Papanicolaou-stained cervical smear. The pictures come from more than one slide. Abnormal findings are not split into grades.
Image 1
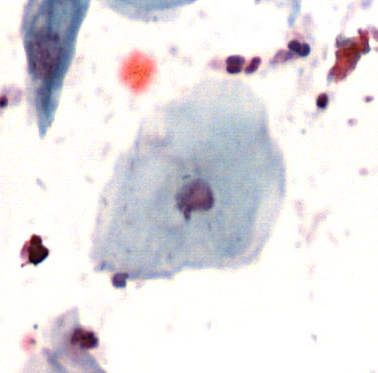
Seen here: normal cells (NILM).
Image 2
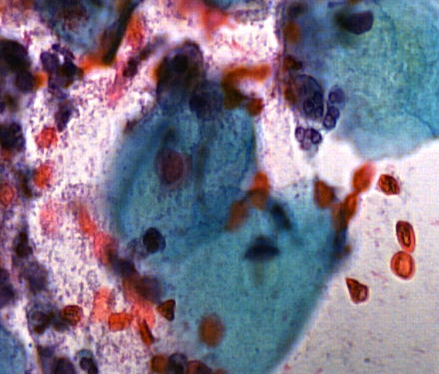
Read as normal cells (NILM).
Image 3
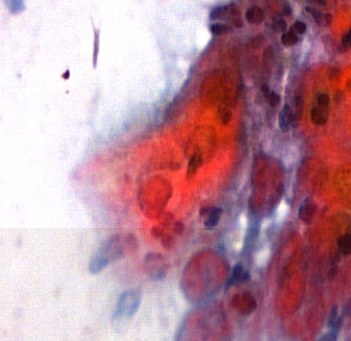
Classified as abnormal cells (epithelial cell abnormality).
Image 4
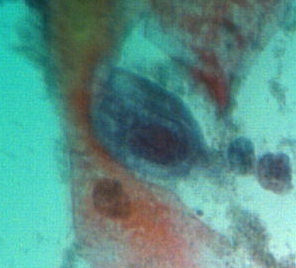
Interpretation: abnormal cells (epithelial cell abnormality).
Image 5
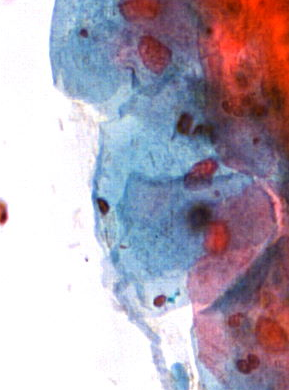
Normal cells (NILM).